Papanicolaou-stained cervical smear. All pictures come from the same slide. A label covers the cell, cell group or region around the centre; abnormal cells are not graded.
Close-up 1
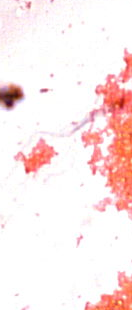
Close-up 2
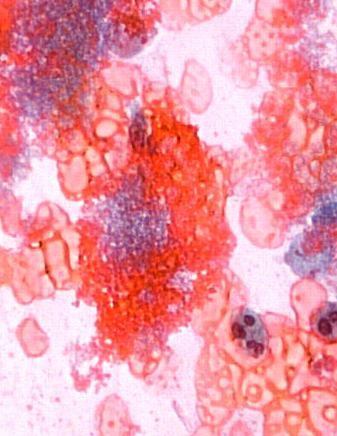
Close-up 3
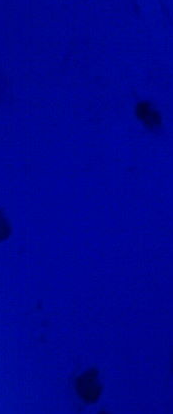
{"close-up_1": "not interpretable", "close-up_2": "not interpretable", "close-up_3": "not interpretable"}